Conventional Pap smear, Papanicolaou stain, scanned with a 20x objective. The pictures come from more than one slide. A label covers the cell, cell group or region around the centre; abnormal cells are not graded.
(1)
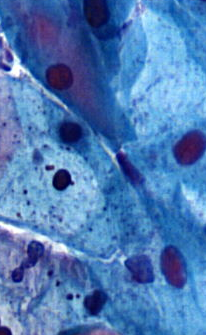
Interpretation: normal, NILM.
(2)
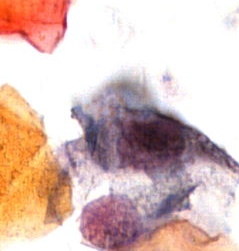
Interpretation: abnormal epithelial cells.
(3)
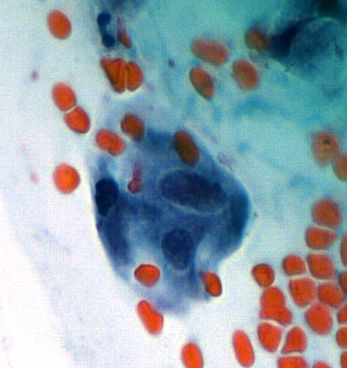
Seen here: abnormal epithelial cells.
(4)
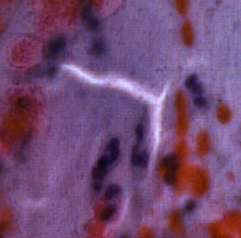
Read as not interpretable.